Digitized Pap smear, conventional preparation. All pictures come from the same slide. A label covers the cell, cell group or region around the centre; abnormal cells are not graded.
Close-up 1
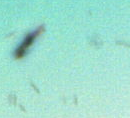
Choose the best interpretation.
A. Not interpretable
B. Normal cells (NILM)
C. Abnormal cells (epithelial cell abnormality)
A. Not interpretable
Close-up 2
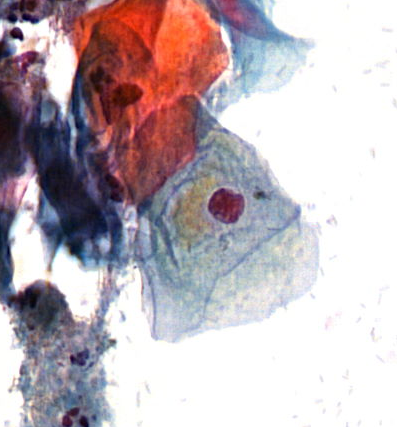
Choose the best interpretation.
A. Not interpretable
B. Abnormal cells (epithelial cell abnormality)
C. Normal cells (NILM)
C. Normal cells (NILM)